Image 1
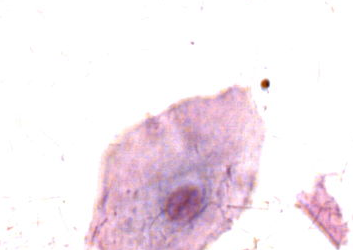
Papanicolaou-stained cervical smear.
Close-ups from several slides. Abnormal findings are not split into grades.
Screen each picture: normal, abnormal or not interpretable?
Interpretation: normal cells (NILM).
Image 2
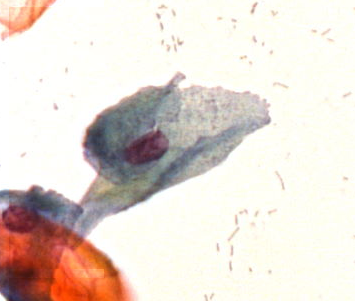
Interpretation: epithelial cell abnormality.
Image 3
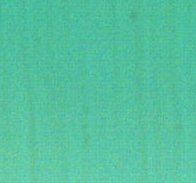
Read as not suitable for evaluation.
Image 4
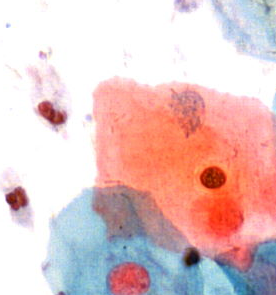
Interpretation: normal cells (NILM).
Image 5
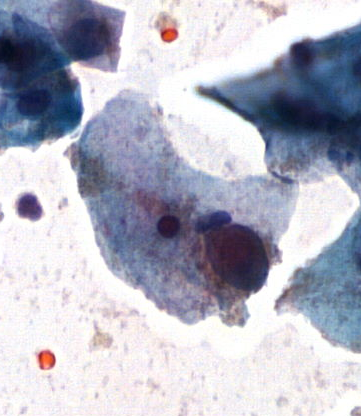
Read as normal cells (NILM).
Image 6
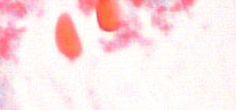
Classified as not suitable for evaluation.
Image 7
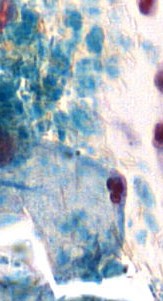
Interpretation: not suitable for evaluation.
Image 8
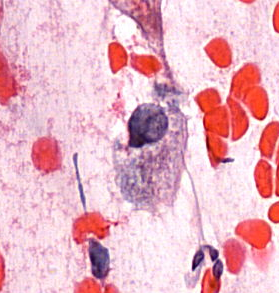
Seen here: not suitable for evaluation.